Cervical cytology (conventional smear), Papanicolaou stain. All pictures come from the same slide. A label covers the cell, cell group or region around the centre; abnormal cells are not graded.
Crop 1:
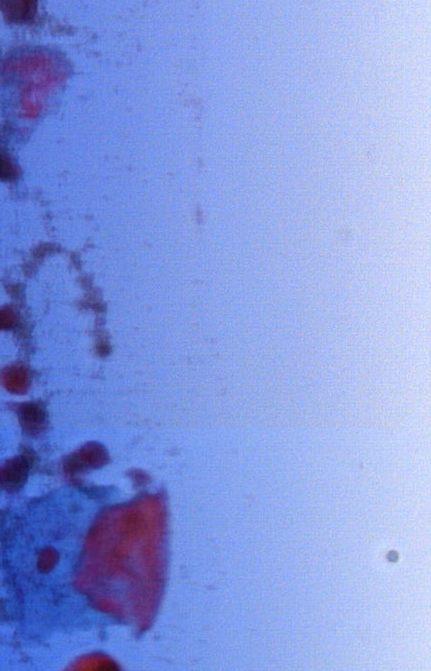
Interpretation: unsuitable for assessment.
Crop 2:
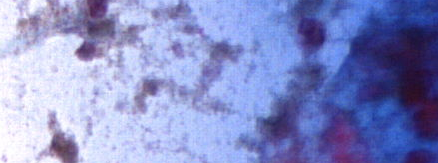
Classified as unsuitable for assessment.
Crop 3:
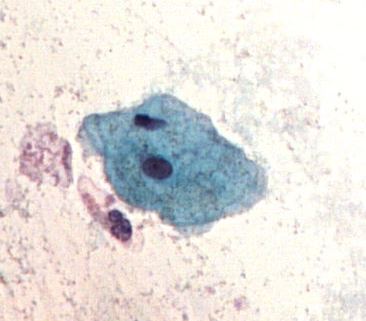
Read as negative for intraepithelial lesion or malignancy (NILM).
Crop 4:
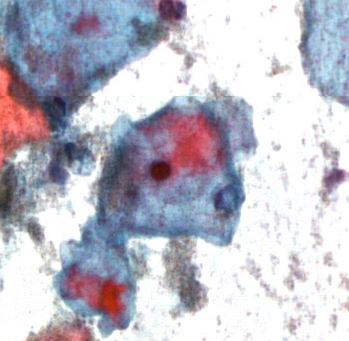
Interpretation: negative for intraepithelial lesion or malignancy (NILM).